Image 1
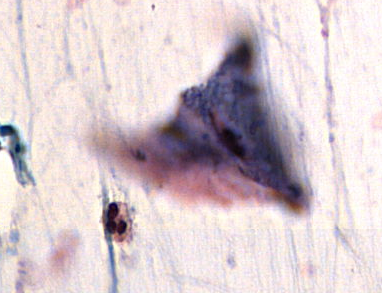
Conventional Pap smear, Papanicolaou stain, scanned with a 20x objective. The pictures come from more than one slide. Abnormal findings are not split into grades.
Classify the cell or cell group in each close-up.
Unsuitable for assessment.
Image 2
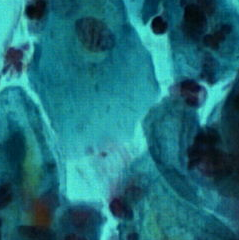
Normal cells (NILM).
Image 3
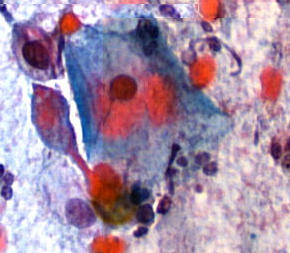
Classified as normal cells (NILM).
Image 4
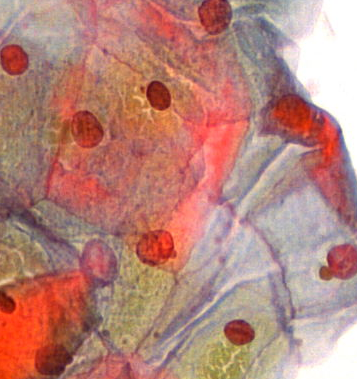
Normal cells (NILM).
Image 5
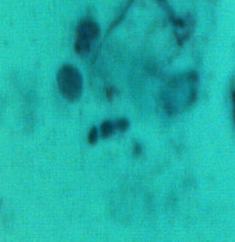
Read as unsuitable for assessment.
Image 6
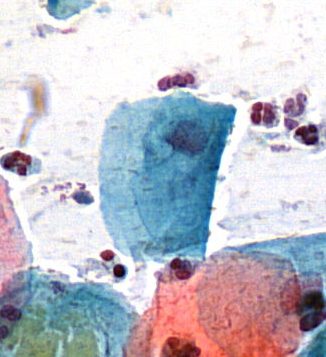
Read as normal cells (NILM).